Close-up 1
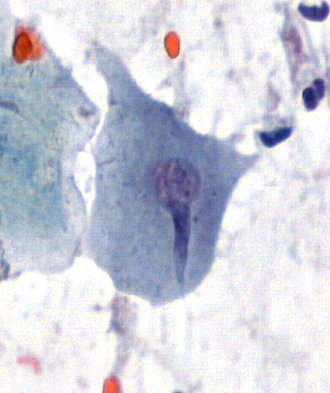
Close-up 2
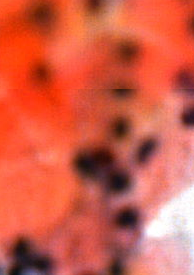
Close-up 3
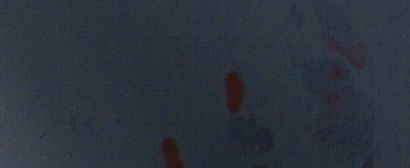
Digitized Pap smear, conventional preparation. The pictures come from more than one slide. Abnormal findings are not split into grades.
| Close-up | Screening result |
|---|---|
| 1 | no epithelial abnormality (NILM) |
| 2 | unsuitable for assessment |
| 3 | unsuitable for assessment |